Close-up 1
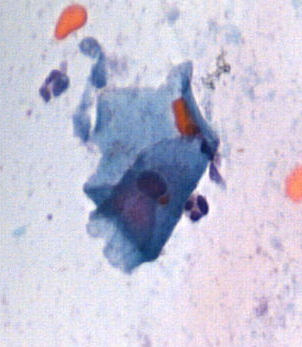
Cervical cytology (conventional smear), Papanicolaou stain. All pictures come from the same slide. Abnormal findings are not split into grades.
Screening result: no epithelial abnormality (NILM)
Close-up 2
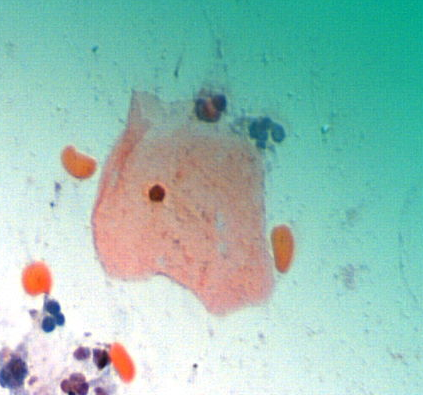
Screening result: no epithelial abnormality (NILM)
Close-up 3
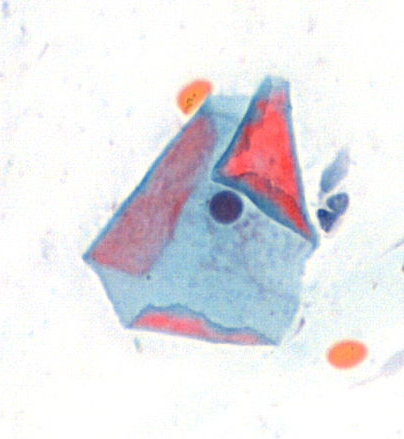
Screening result: no epithelial abnormality (NILM)
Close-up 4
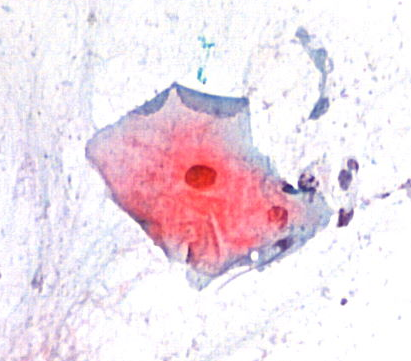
Screening result: no epithelial abnormality (NILM)
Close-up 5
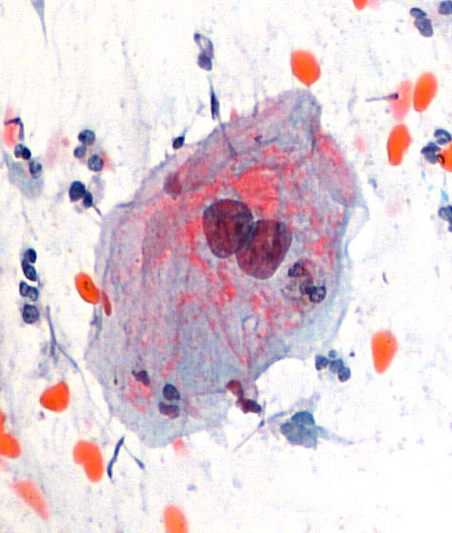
Screening result: abnormal epithelial cells